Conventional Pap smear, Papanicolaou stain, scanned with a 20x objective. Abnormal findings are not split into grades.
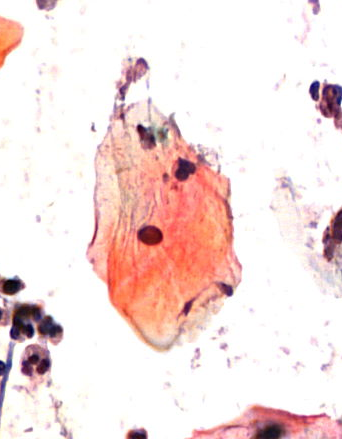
Screening result: no epithelial abnormality (NILM)